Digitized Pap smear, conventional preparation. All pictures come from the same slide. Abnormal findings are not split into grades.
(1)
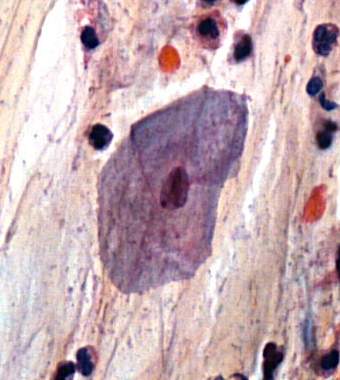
Normal cells (NILM).
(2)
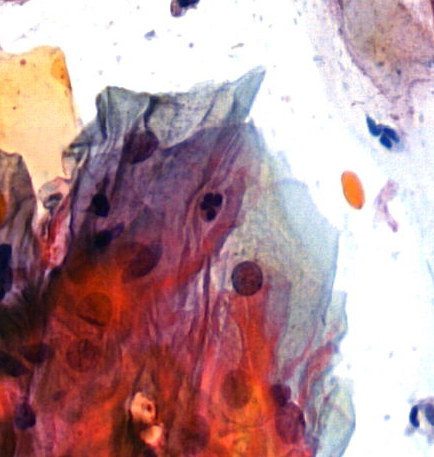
Read as normal cells (NILM).
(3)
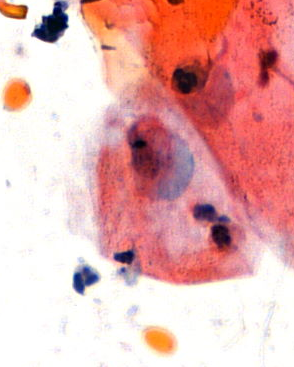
Interpretation: epithelial cell abnormality.